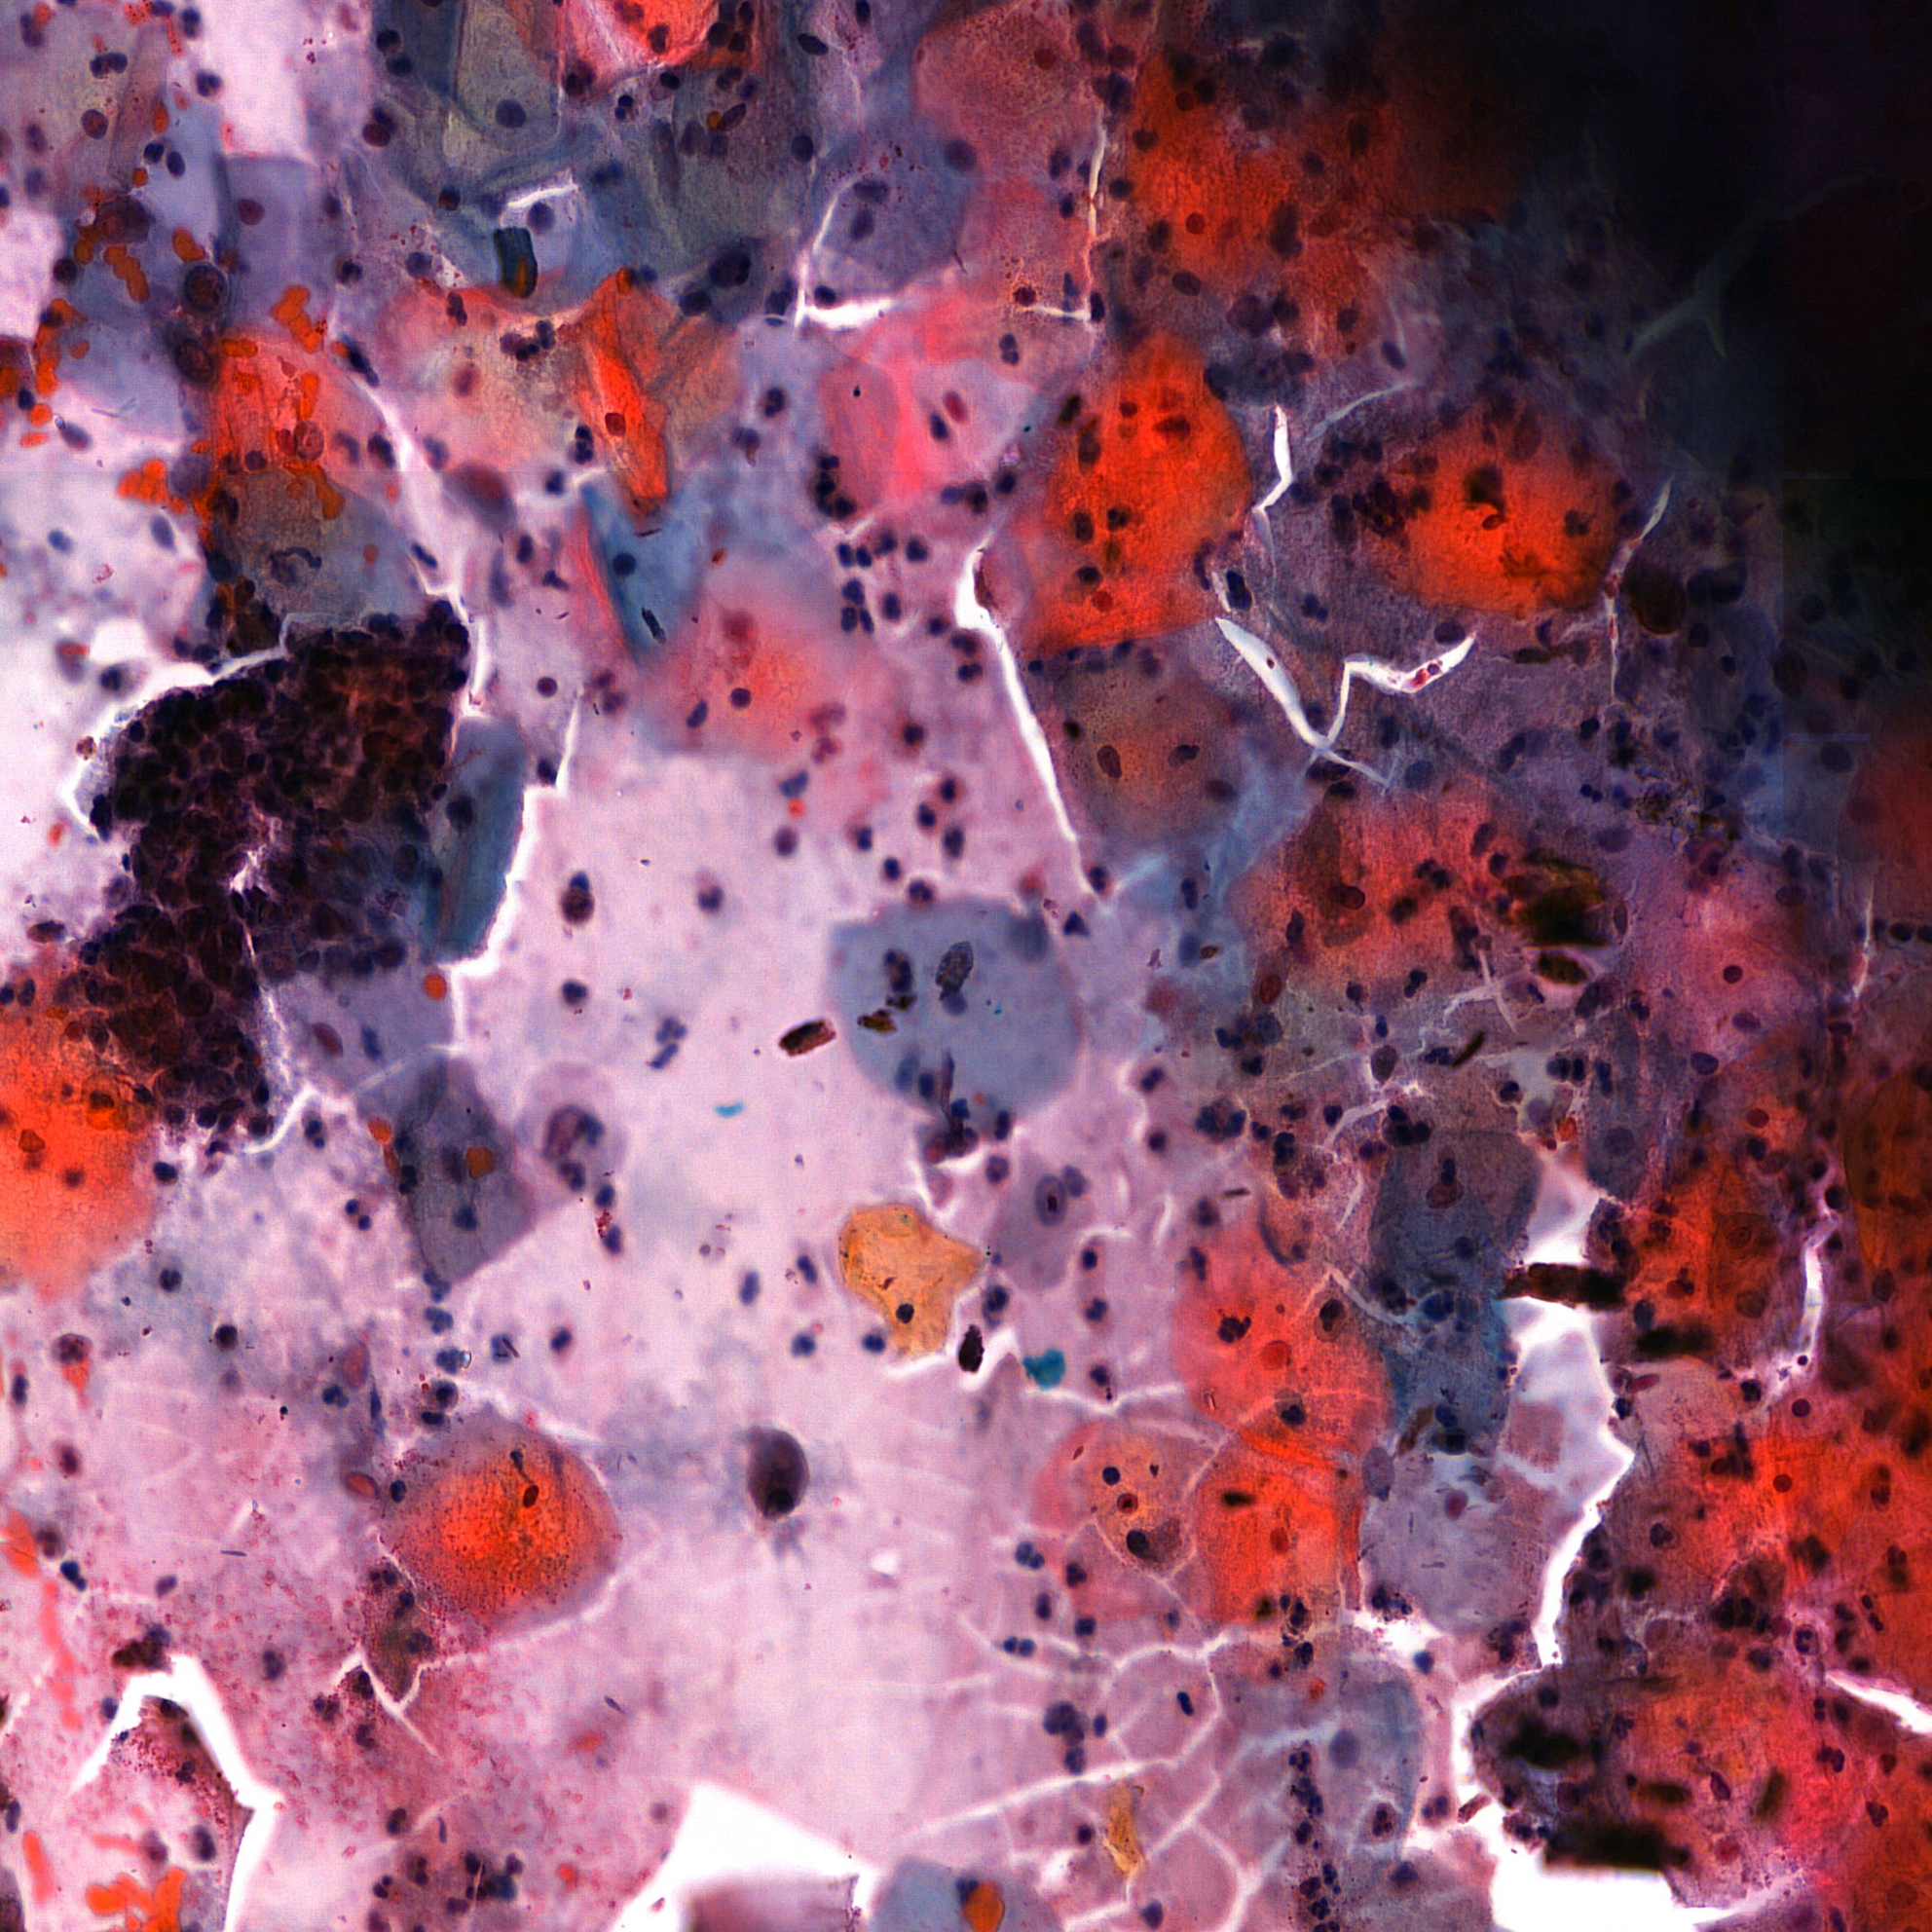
Digitized Pap smear, conventional preparation.
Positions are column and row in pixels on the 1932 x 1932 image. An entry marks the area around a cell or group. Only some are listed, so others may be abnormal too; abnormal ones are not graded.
Normal cells (NILM) at column 325, row 257
Normal cells (NILM) at column 1114, row 500
Normal cells (NILM) at column 912, row 1021
Abnormal cells (epithelial cell abnormality) at column 85, row 1149
Normal cells (NILM) at column 1689, row 1254
Normal cells (NILM) at column 1284, row 1438
Normal cells (NILM) at column 1389, row 1715